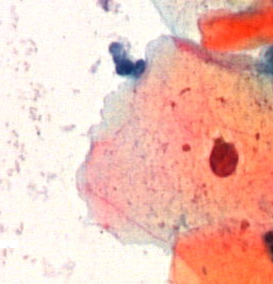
Cervical cytology (conventional smear), Papanicolaou stain.
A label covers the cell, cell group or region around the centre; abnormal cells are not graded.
Read as no epithelial abnormality (NILM).